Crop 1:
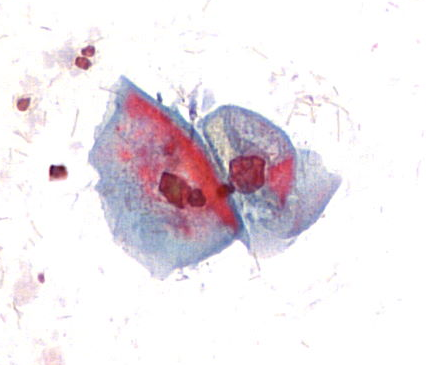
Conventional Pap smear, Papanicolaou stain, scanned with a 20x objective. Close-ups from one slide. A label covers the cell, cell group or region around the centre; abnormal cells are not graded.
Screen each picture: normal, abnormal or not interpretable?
Classified as abnormal cells (epithelial cell abnormality).
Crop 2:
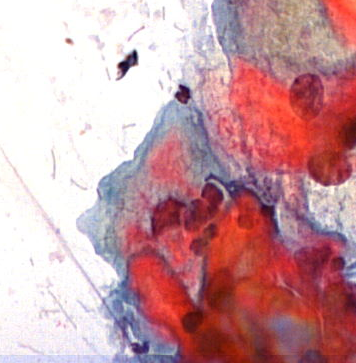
Read as negative for intraepithelial lesion or malignancy (NILM).
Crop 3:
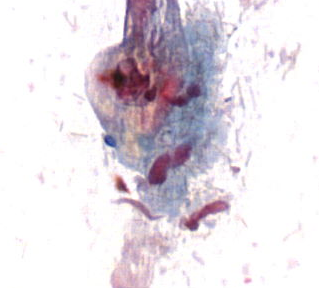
Seen here: negative for intraepithelial lesion or malignancy (NILM).
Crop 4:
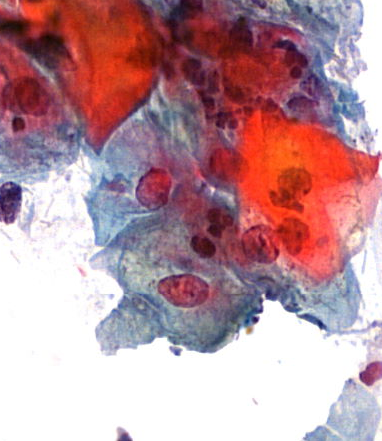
Seen here: abnormal cells (epithelial cell abnormality).
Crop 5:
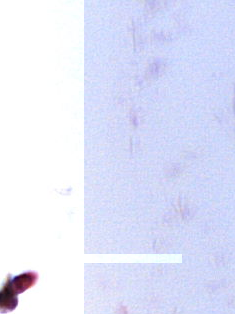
Interpretation: not suitable for evaluation.